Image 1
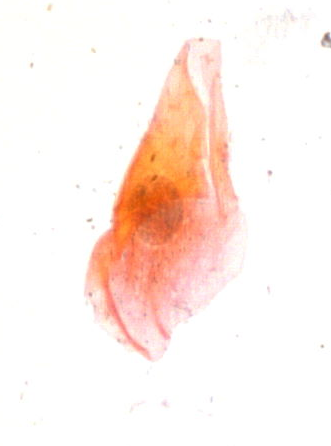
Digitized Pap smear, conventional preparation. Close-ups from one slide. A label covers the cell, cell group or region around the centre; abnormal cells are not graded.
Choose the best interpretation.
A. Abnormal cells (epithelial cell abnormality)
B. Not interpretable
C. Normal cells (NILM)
A. Abnormal cells (epithelial cell abnormality)
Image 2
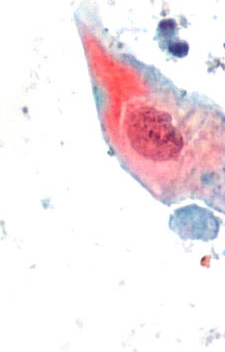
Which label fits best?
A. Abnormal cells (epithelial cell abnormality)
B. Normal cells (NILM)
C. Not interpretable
A. Abnormal cells (epithelial cell abnormality)